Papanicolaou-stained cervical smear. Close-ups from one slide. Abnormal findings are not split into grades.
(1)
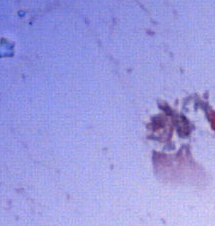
Interpretation: unsuitable for assessment.
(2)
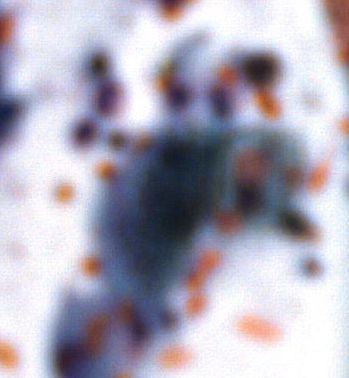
Classified as unsuitable for assessment.
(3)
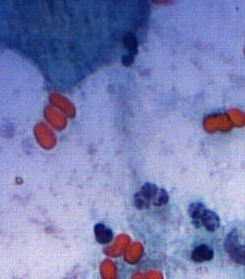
Unsuitable for assessment.
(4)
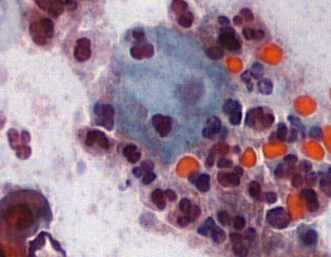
Classified as unsuitable for assessment.
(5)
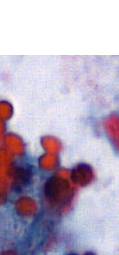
Classified as unsuitable for assessment.